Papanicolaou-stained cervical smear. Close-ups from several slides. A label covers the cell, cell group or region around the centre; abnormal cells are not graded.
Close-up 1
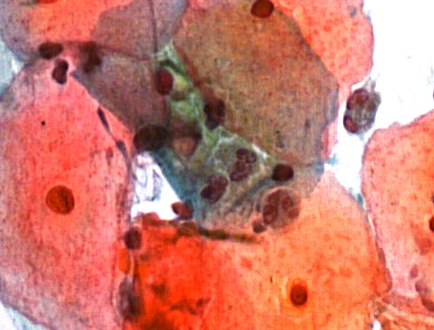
Read as normal, NILM.
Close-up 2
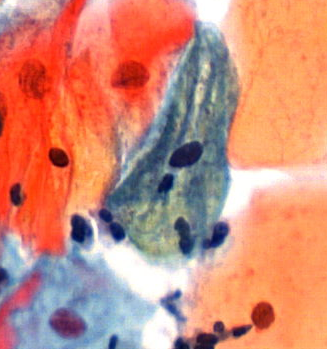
Read as normal, NILM.
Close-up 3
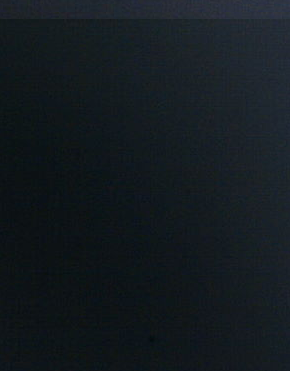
Interpretation: unsuitable for assessment.
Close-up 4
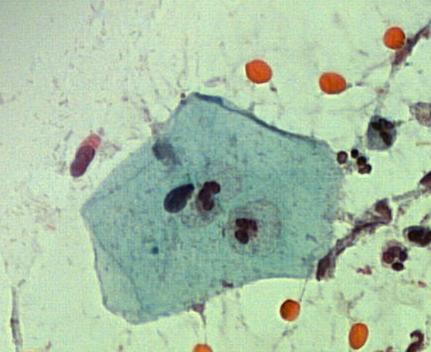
Read as normal, NILM.
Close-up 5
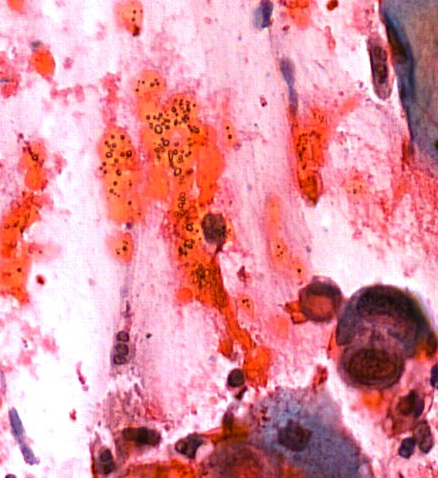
Interpretation: unsuitable for assessment.